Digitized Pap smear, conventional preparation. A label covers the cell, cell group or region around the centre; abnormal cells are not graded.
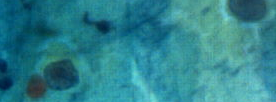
Seen here: unsuitable for assessment.